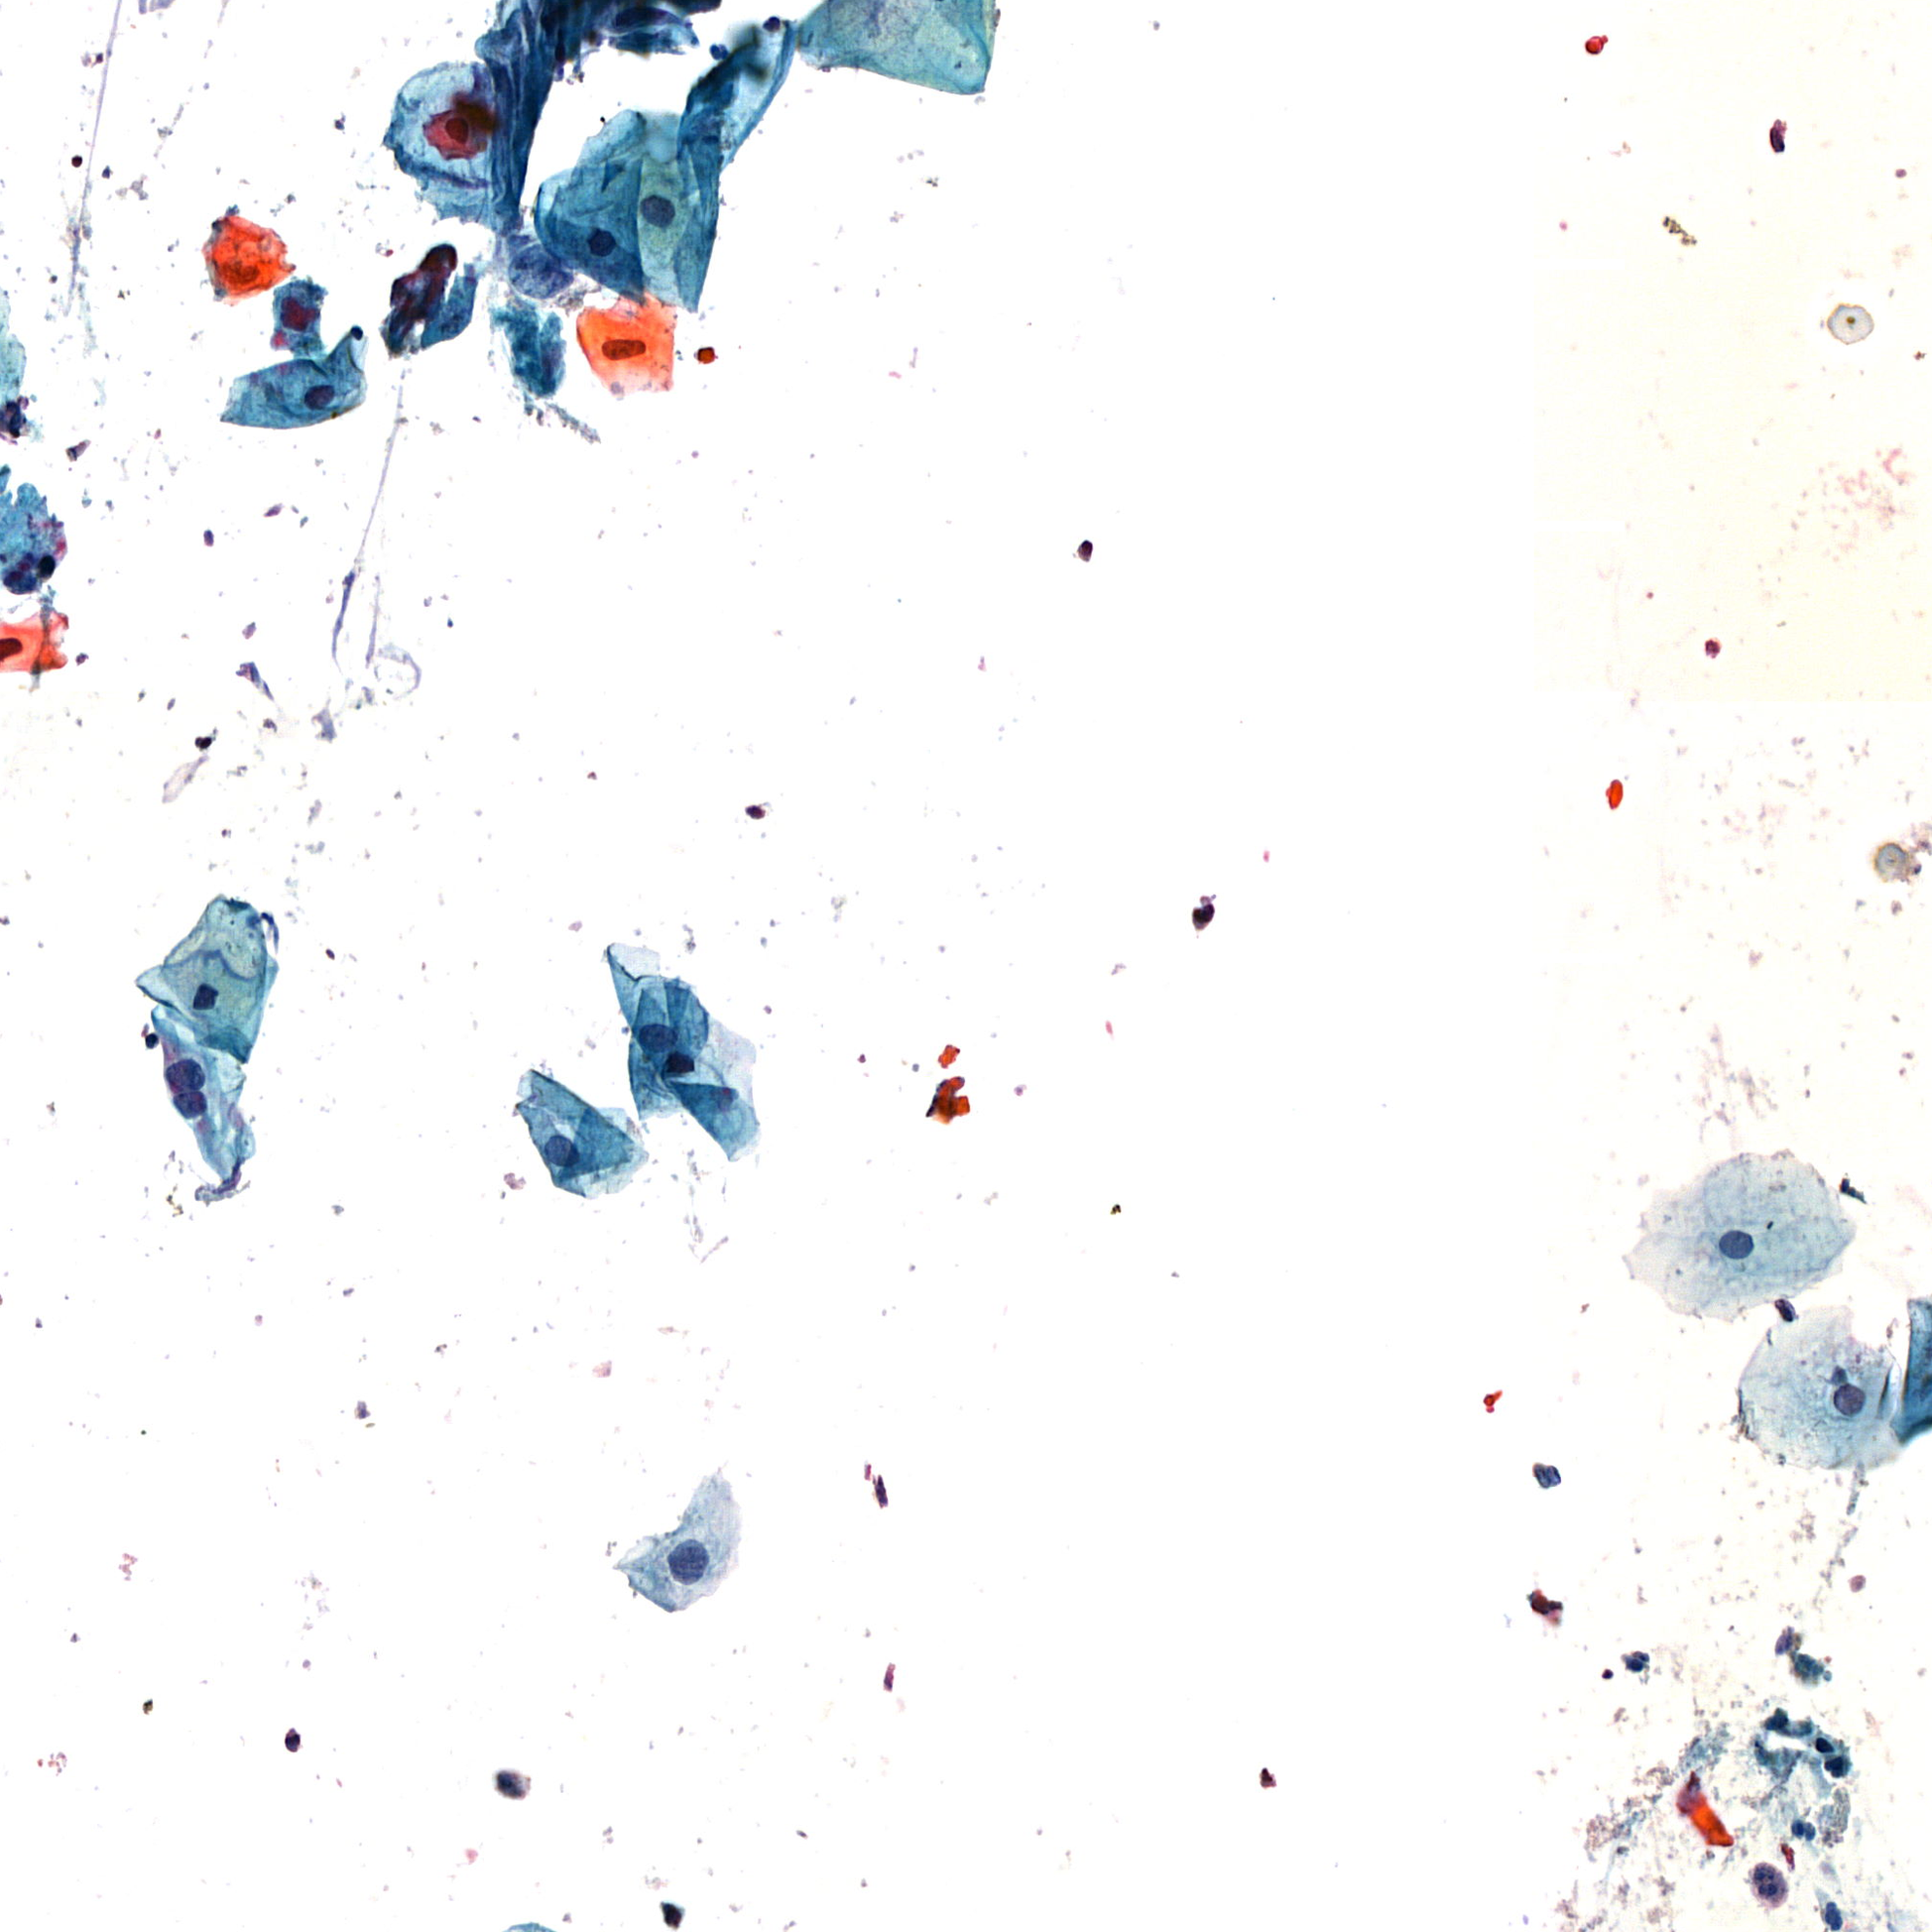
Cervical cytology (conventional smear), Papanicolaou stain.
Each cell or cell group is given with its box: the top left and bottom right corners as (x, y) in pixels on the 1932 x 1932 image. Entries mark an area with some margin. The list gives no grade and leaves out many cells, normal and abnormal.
Abnormal cells (epithelial cell abnormality): (397, 23), (806, 484); (109, 122), (405, 433); (56, 808), (363, 1202); (130, 1035), (339, 1249)
No epithelial abnormality (NILM): (435, 981), (721, 1280); (1607, 1076), (1932, 1395)